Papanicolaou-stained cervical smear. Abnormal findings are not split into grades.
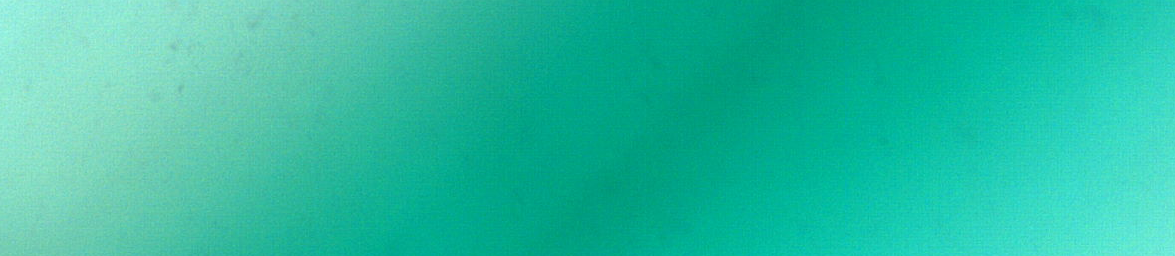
Classified as not interpretable.